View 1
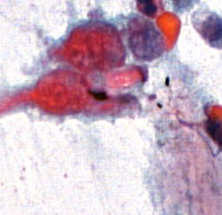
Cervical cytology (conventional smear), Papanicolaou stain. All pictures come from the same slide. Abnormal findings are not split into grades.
Classified as abnormal cells (epithelial cell abnormality).
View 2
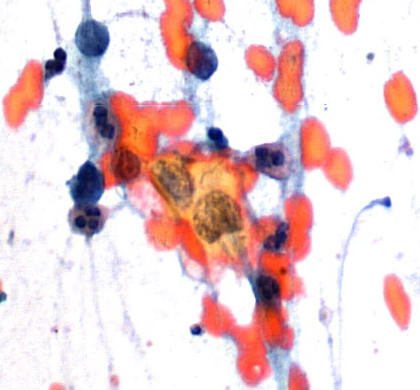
Read as abnormal cells (epithelial cell abnormality).
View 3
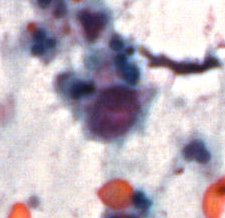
Seen here: abnormal cells (epithelial cell abnormality).
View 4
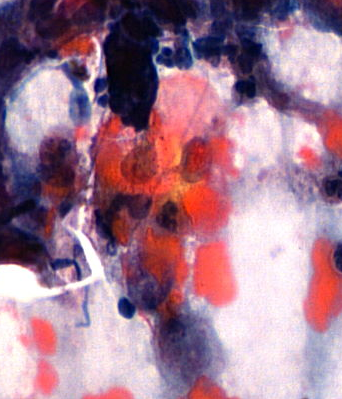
Abnormal cells (epithelial cell abnormality).
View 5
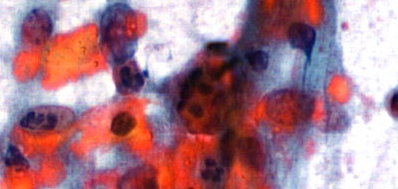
Read as abnormal cells (epithelial cell abnormality).